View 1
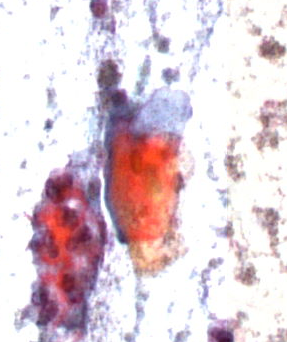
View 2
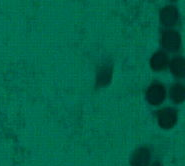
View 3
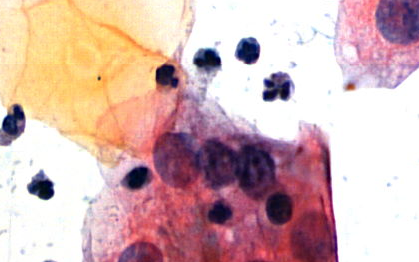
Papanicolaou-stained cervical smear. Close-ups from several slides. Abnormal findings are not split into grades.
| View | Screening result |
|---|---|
| 1 | unsuitable for assessment |
| 2 | unsuitable for assessment |
| 3 | epithelial cell abnormality |